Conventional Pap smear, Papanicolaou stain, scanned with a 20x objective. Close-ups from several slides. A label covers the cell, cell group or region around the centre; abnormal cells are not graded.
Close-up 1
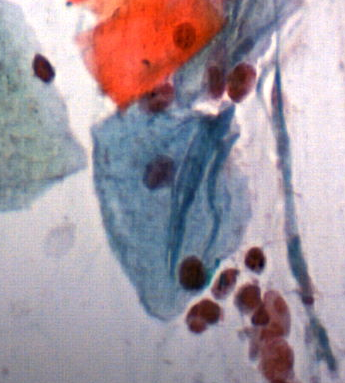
Screening result: no epithelial abnormality (NILM)
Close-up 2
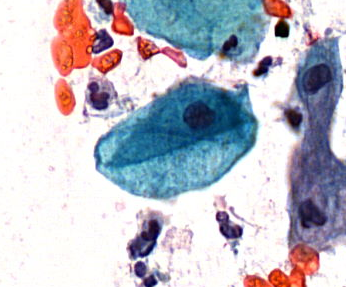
Screening result: no epithelial abnormality (NILM)
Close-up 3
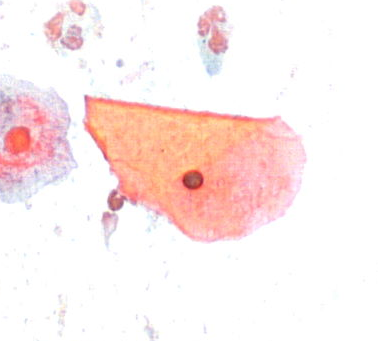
Screening result: no epithelial abnormality (NILM)
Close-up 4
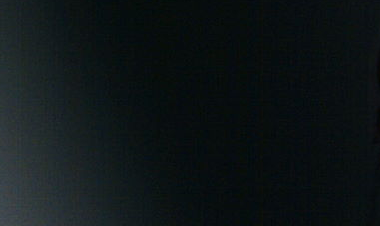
Screening result: not suitable for evaluation
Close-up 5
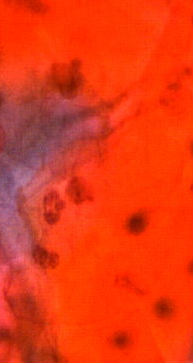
Screening result: no epithelial abnormality (NILM)
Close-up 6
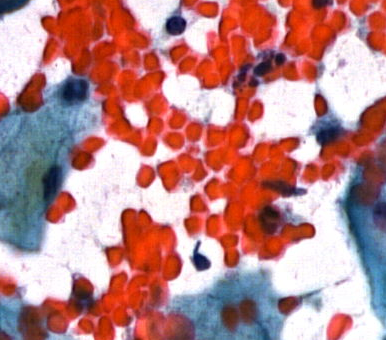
Screening result: no epithelial abnormality (NILM)
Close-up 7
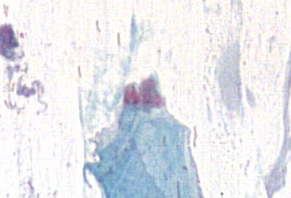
Screening result: not suitable for evaluation
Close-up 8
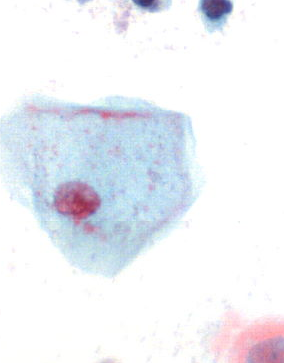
Screening result: no epithelial abnormality (NILM)